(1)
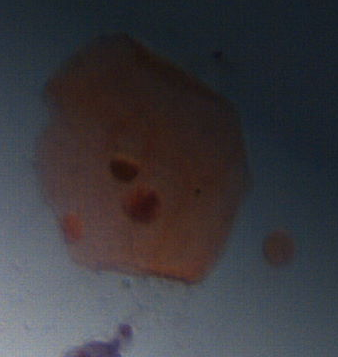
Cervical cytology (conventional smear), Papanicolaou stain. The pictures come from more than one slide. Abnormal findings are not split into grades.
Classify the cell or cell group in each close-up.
Classified as unsuitable for assessment.
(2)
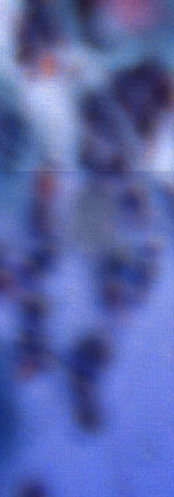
Unsuitable for assessment.
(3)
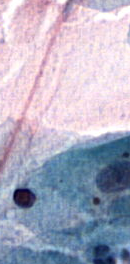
Interpretation: no epithelial abnormality (NILM).
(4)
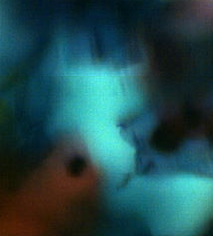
Interpretation: unsuitable for assessment.
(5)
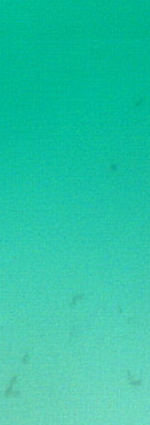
Seen here: unsuitable for assessment.